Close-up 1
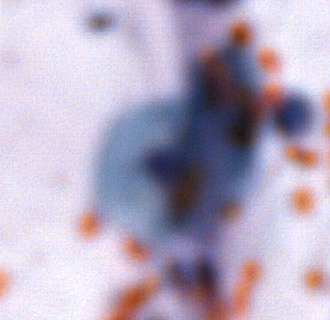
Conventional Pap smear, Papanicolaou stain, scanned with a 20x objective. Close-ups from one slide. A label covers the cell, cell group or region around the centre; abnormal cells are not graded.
Screening result: not suitable for evaluation
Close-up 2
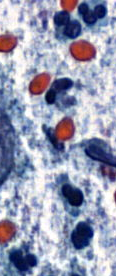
Screening result: not suitable for evaluation
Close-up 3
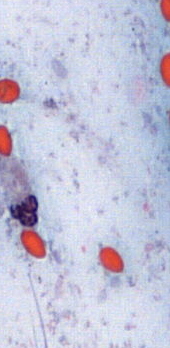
Screening result: not suitable for evaluation
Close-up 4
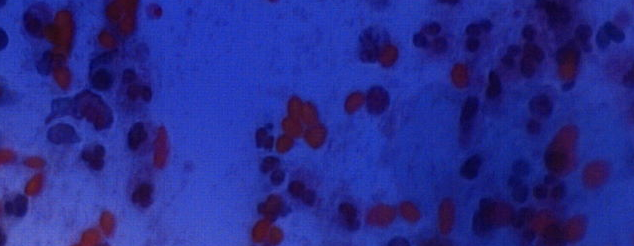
Screening result: not suitable for evaluation
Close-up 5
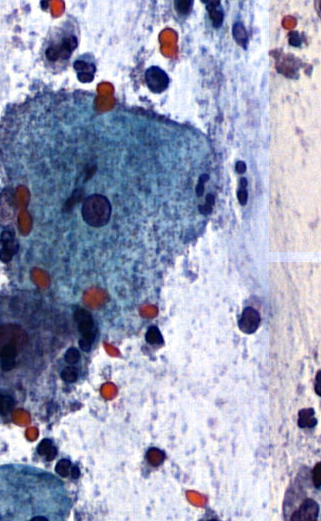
Screening result: negative for intraepithelial lesion or malignancy (NILM)